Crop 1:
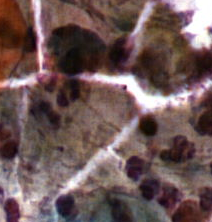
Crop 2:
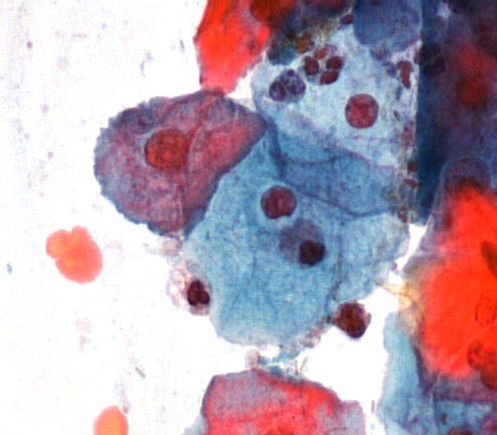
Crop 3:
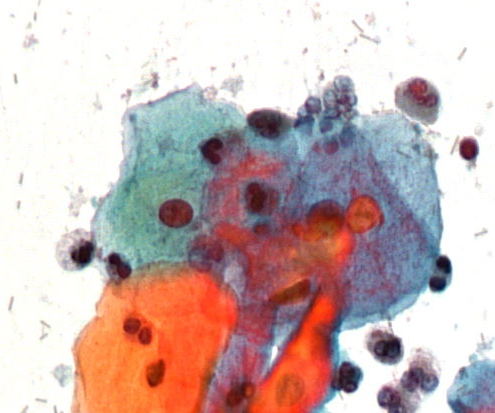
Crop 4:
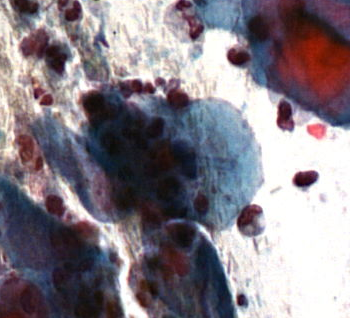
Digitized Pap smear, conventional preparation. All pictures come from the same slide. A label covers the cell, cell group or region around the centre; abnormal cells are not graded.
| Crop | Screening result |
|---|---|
| 1 | not suitable for evaluation |
| 2 | no epithelial abnormality (NILM) |
| 3 | no epithelial abnormality (NILM) |
| 4 | no epithelial abnormality (NILM) |